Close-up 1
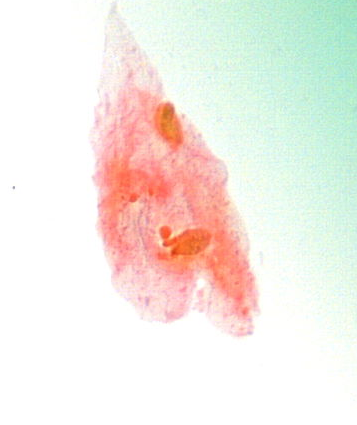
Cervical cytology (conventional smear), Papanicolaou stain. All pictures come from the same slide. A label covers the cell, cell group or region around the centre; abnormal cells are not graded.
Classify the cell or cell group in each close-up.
Read as not interpretable.
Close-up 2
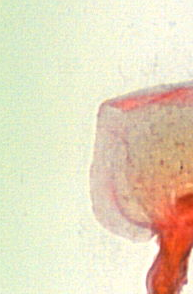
Read as not interpretable.
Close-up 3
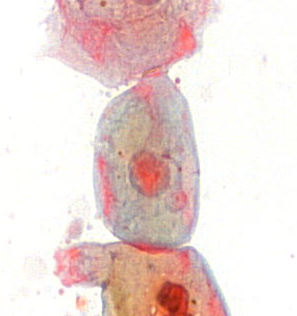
Interpretation: epithelial cell abnormality.
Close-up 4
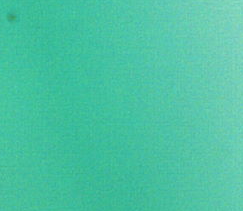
Not interpretable.
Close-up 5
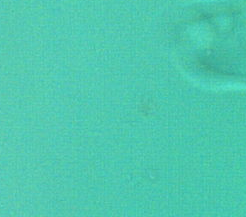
Classified as not interpretable.